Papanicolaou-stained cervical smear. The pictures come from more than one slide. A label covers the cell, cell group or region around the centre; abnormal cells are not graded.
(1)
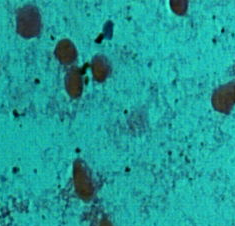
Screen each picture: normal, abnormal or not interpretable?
Seen here: not interpretable.
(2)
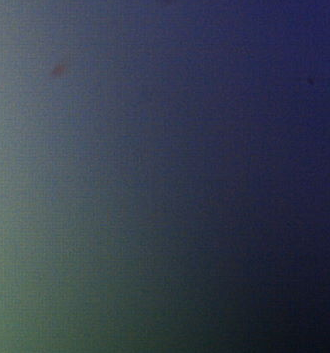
Classified as not interpretable.
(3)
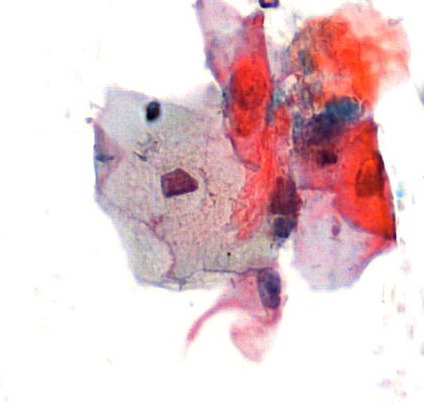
Interpretation: normal, NILM.
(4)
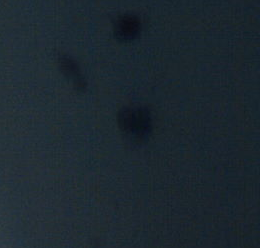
Seen here: not interpretable.